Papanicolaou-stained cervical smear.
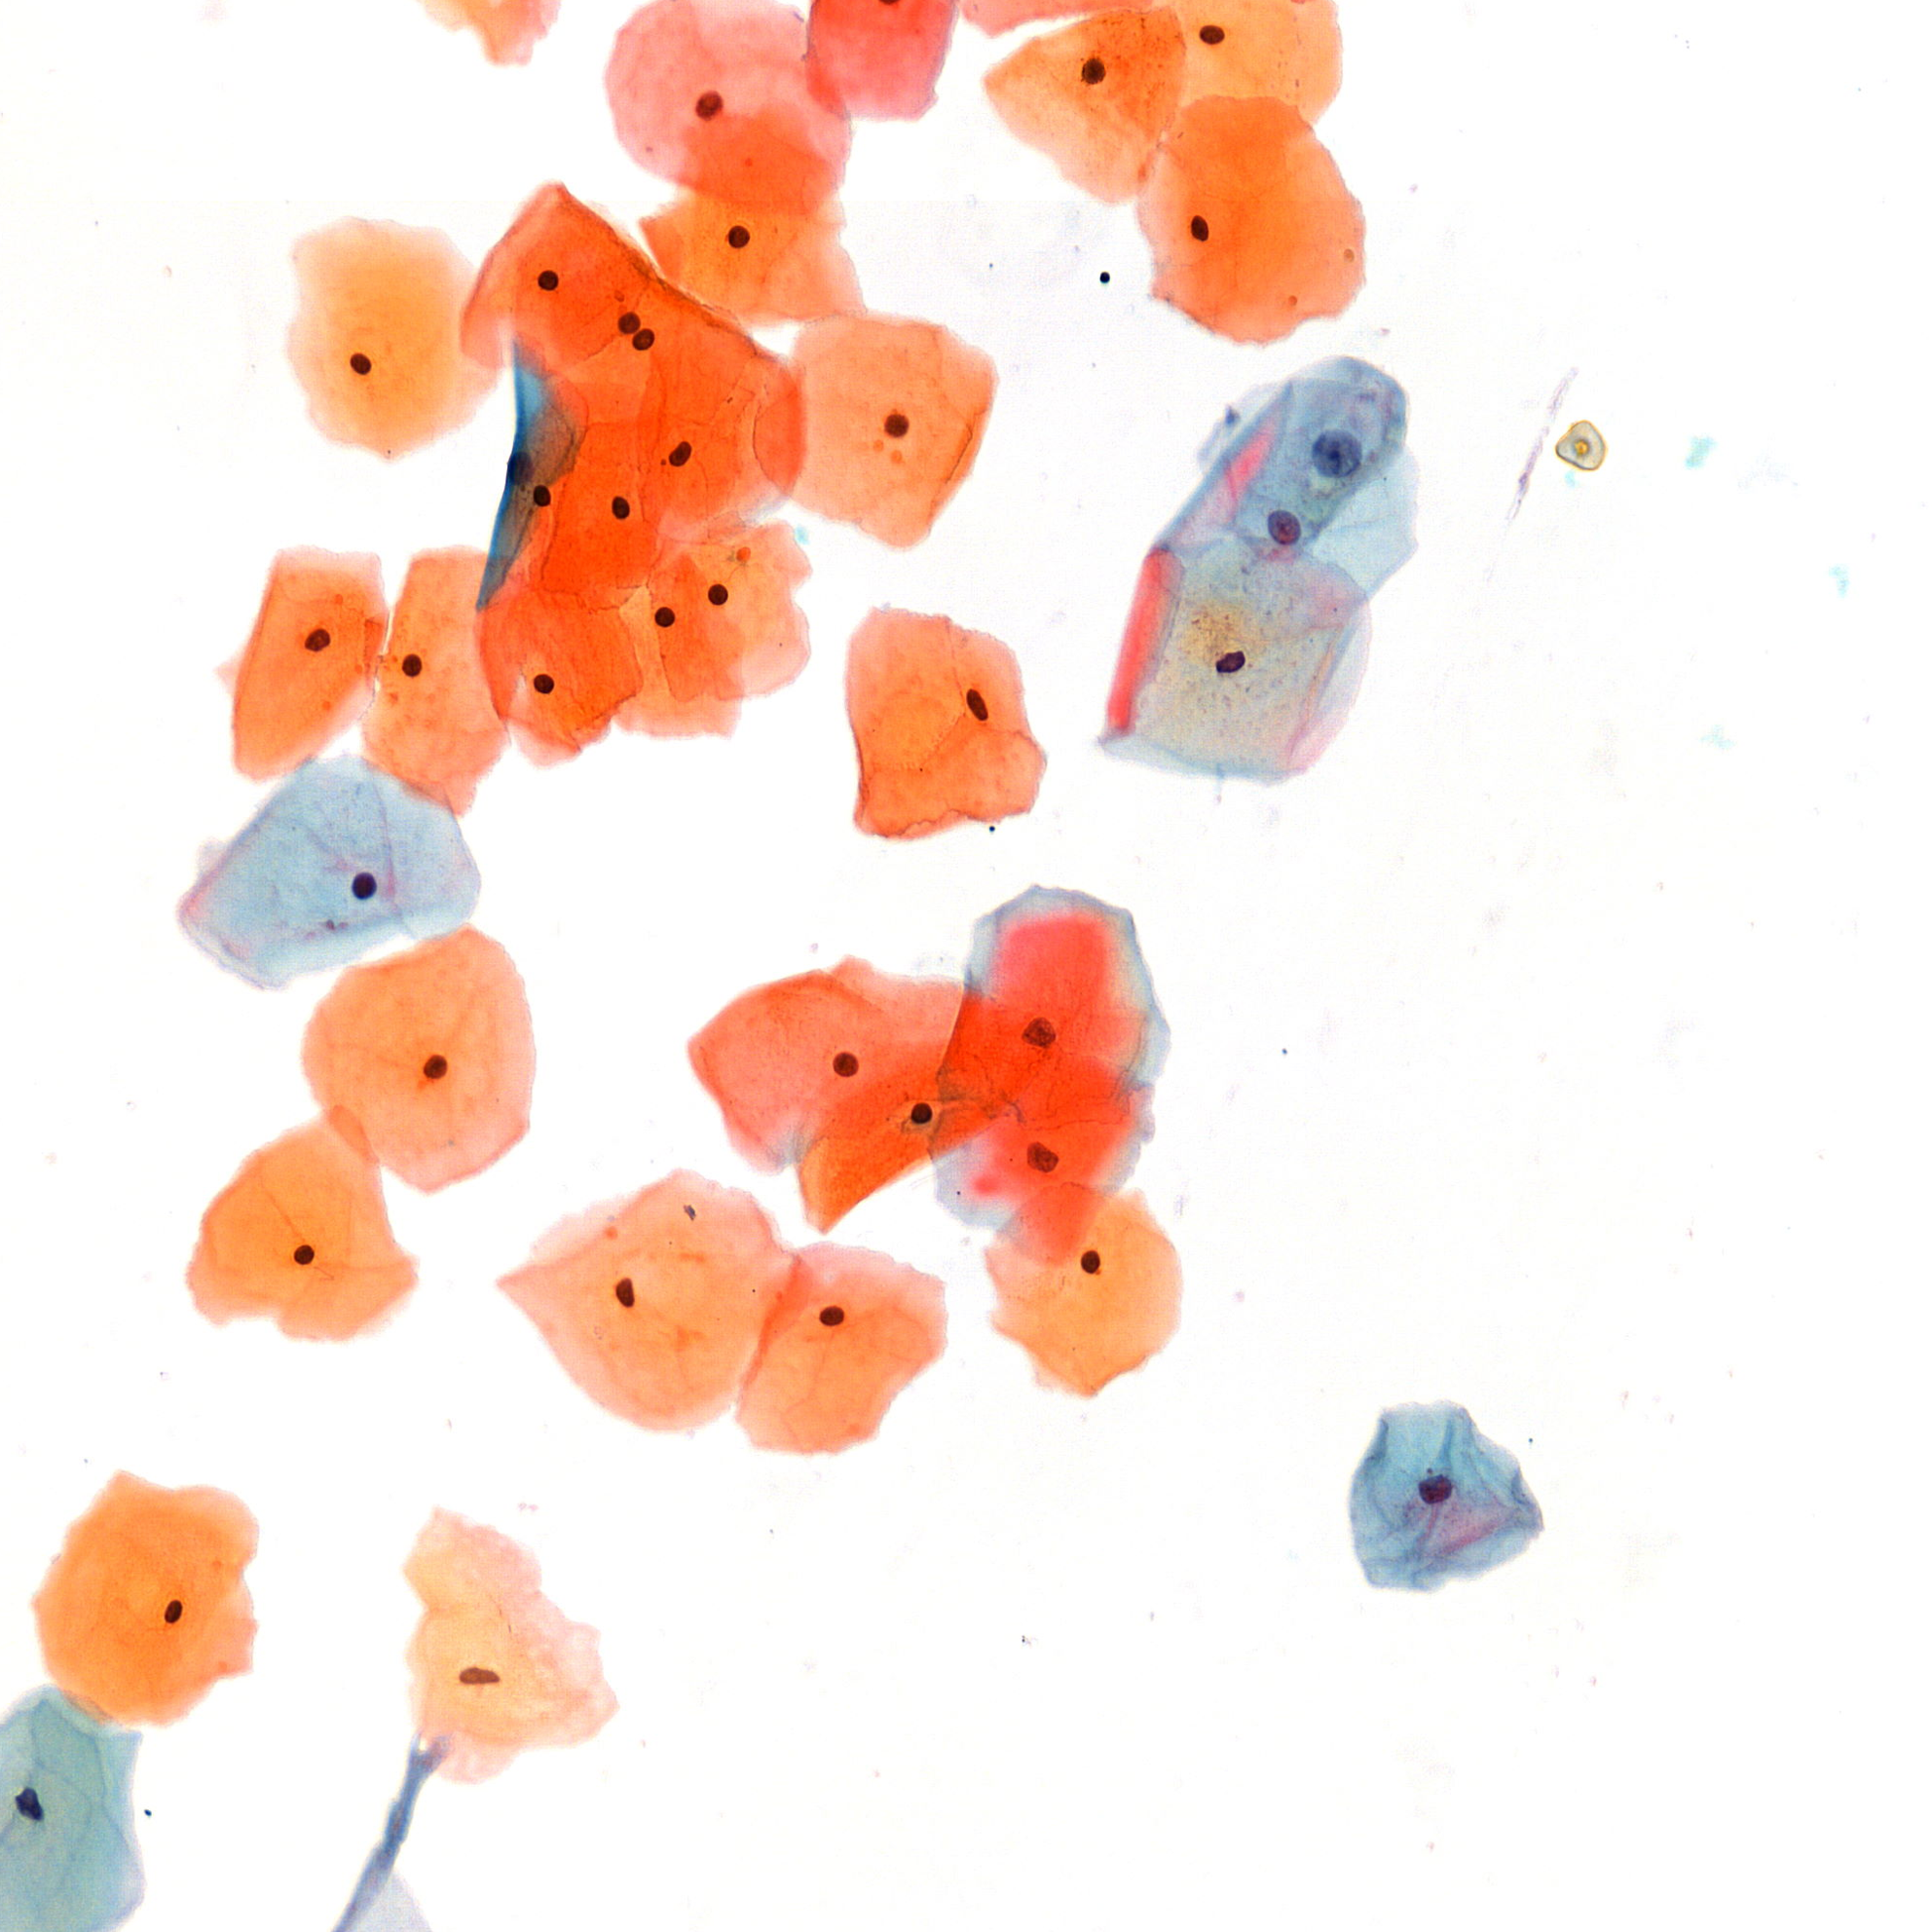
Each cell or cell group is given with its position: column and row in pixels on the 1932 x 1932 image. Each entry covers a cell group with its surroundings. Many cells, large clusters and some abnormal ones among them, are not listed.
Normal cells (NILM): column 1206, row 216; column 387, row 337; column 947, row 728; column 426, row 1063; column 301, row 1248; column 1435, row 1497; column 180, row 1599; column 512, row 1644; column 61, row 1783